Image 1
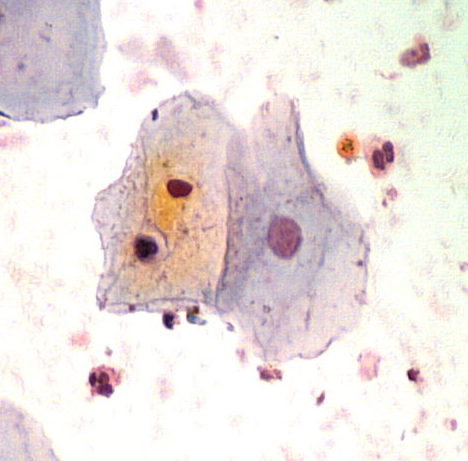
Cervical cytology (conventional smear), Papanicolaou stain.
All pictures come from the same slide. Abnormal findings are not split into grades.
Read as normal cells (NILM).
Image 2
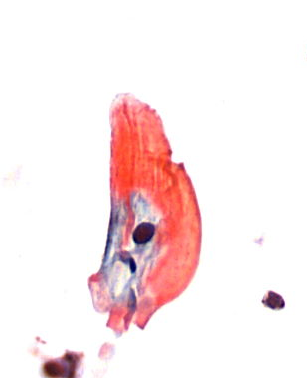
Classified as normal cells (NILM).
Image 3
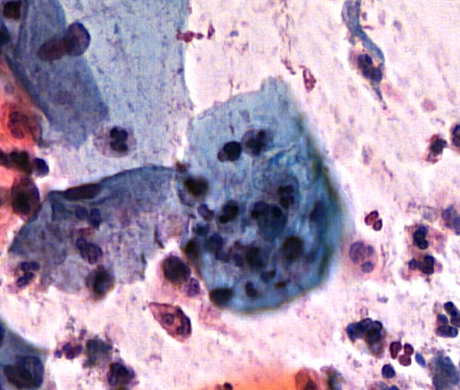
Normal cells (NILM).
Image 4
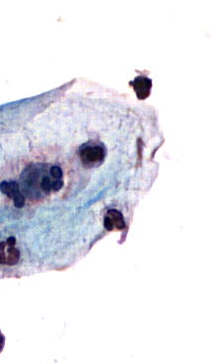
Normal cells (NILM).